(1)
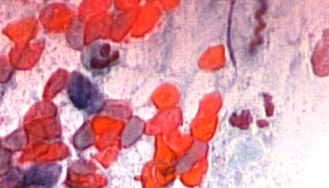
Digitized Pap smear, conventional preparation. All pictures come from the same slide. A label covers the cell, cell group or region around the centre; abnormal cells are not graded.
{"screening_result": "not interpretable"}
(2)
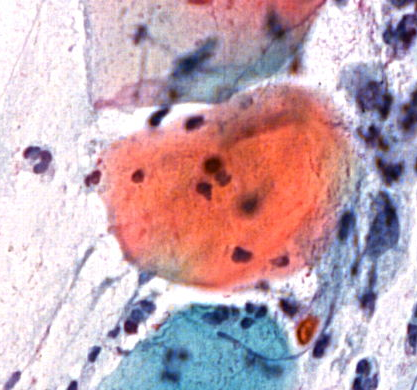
{"screening_result": "normal cells (NILM)"}
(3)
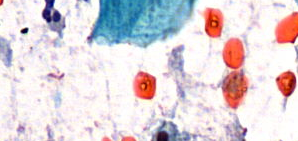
{"screening_result": "not interpretable"}
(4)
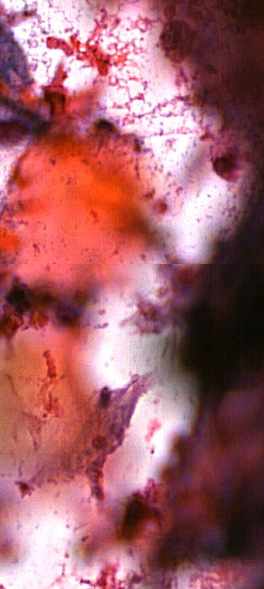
{"screening_result": "not interpretable"}
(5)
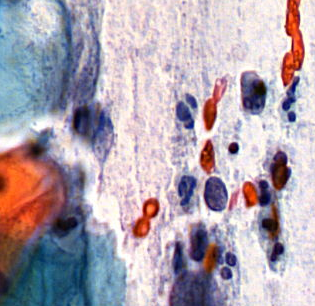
{"screening_result": "not interpretable"}